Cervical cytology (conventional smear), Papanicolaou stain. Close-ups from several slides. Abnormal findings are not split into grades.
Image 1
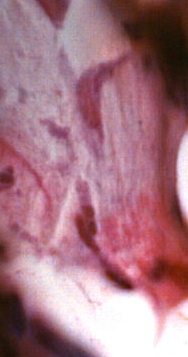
Not suitable for evaluation.
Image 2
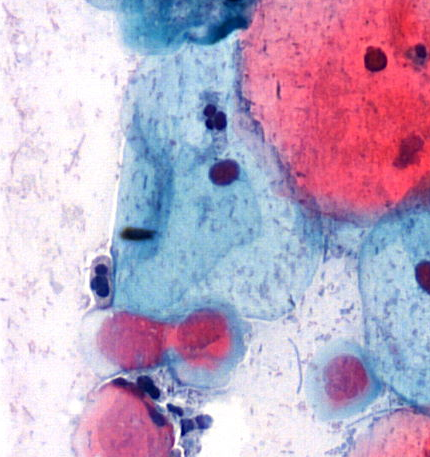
Interpretation: epithelial cell abnormality.
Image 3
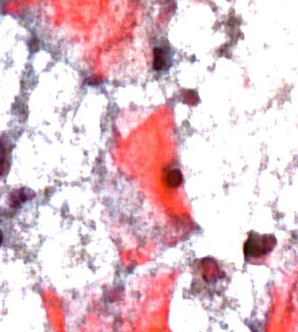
Interpretation: negative for intraepithelial lesion or malignancy (NILM).
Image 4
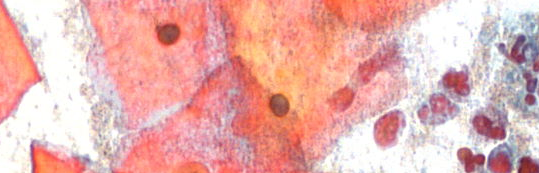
Interpretation: negative for intraepithelial lesion or malignancy (NILM).
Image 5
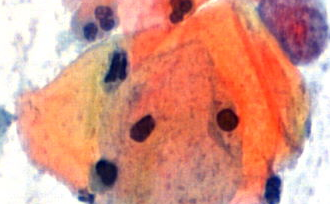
Classified as negative for intraepithelial lesion or malignancy (NILM).
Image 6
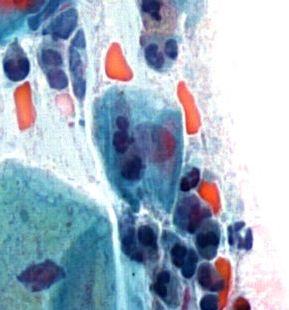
Read as negative for intraepithelial lesion or malignancy (NILM).